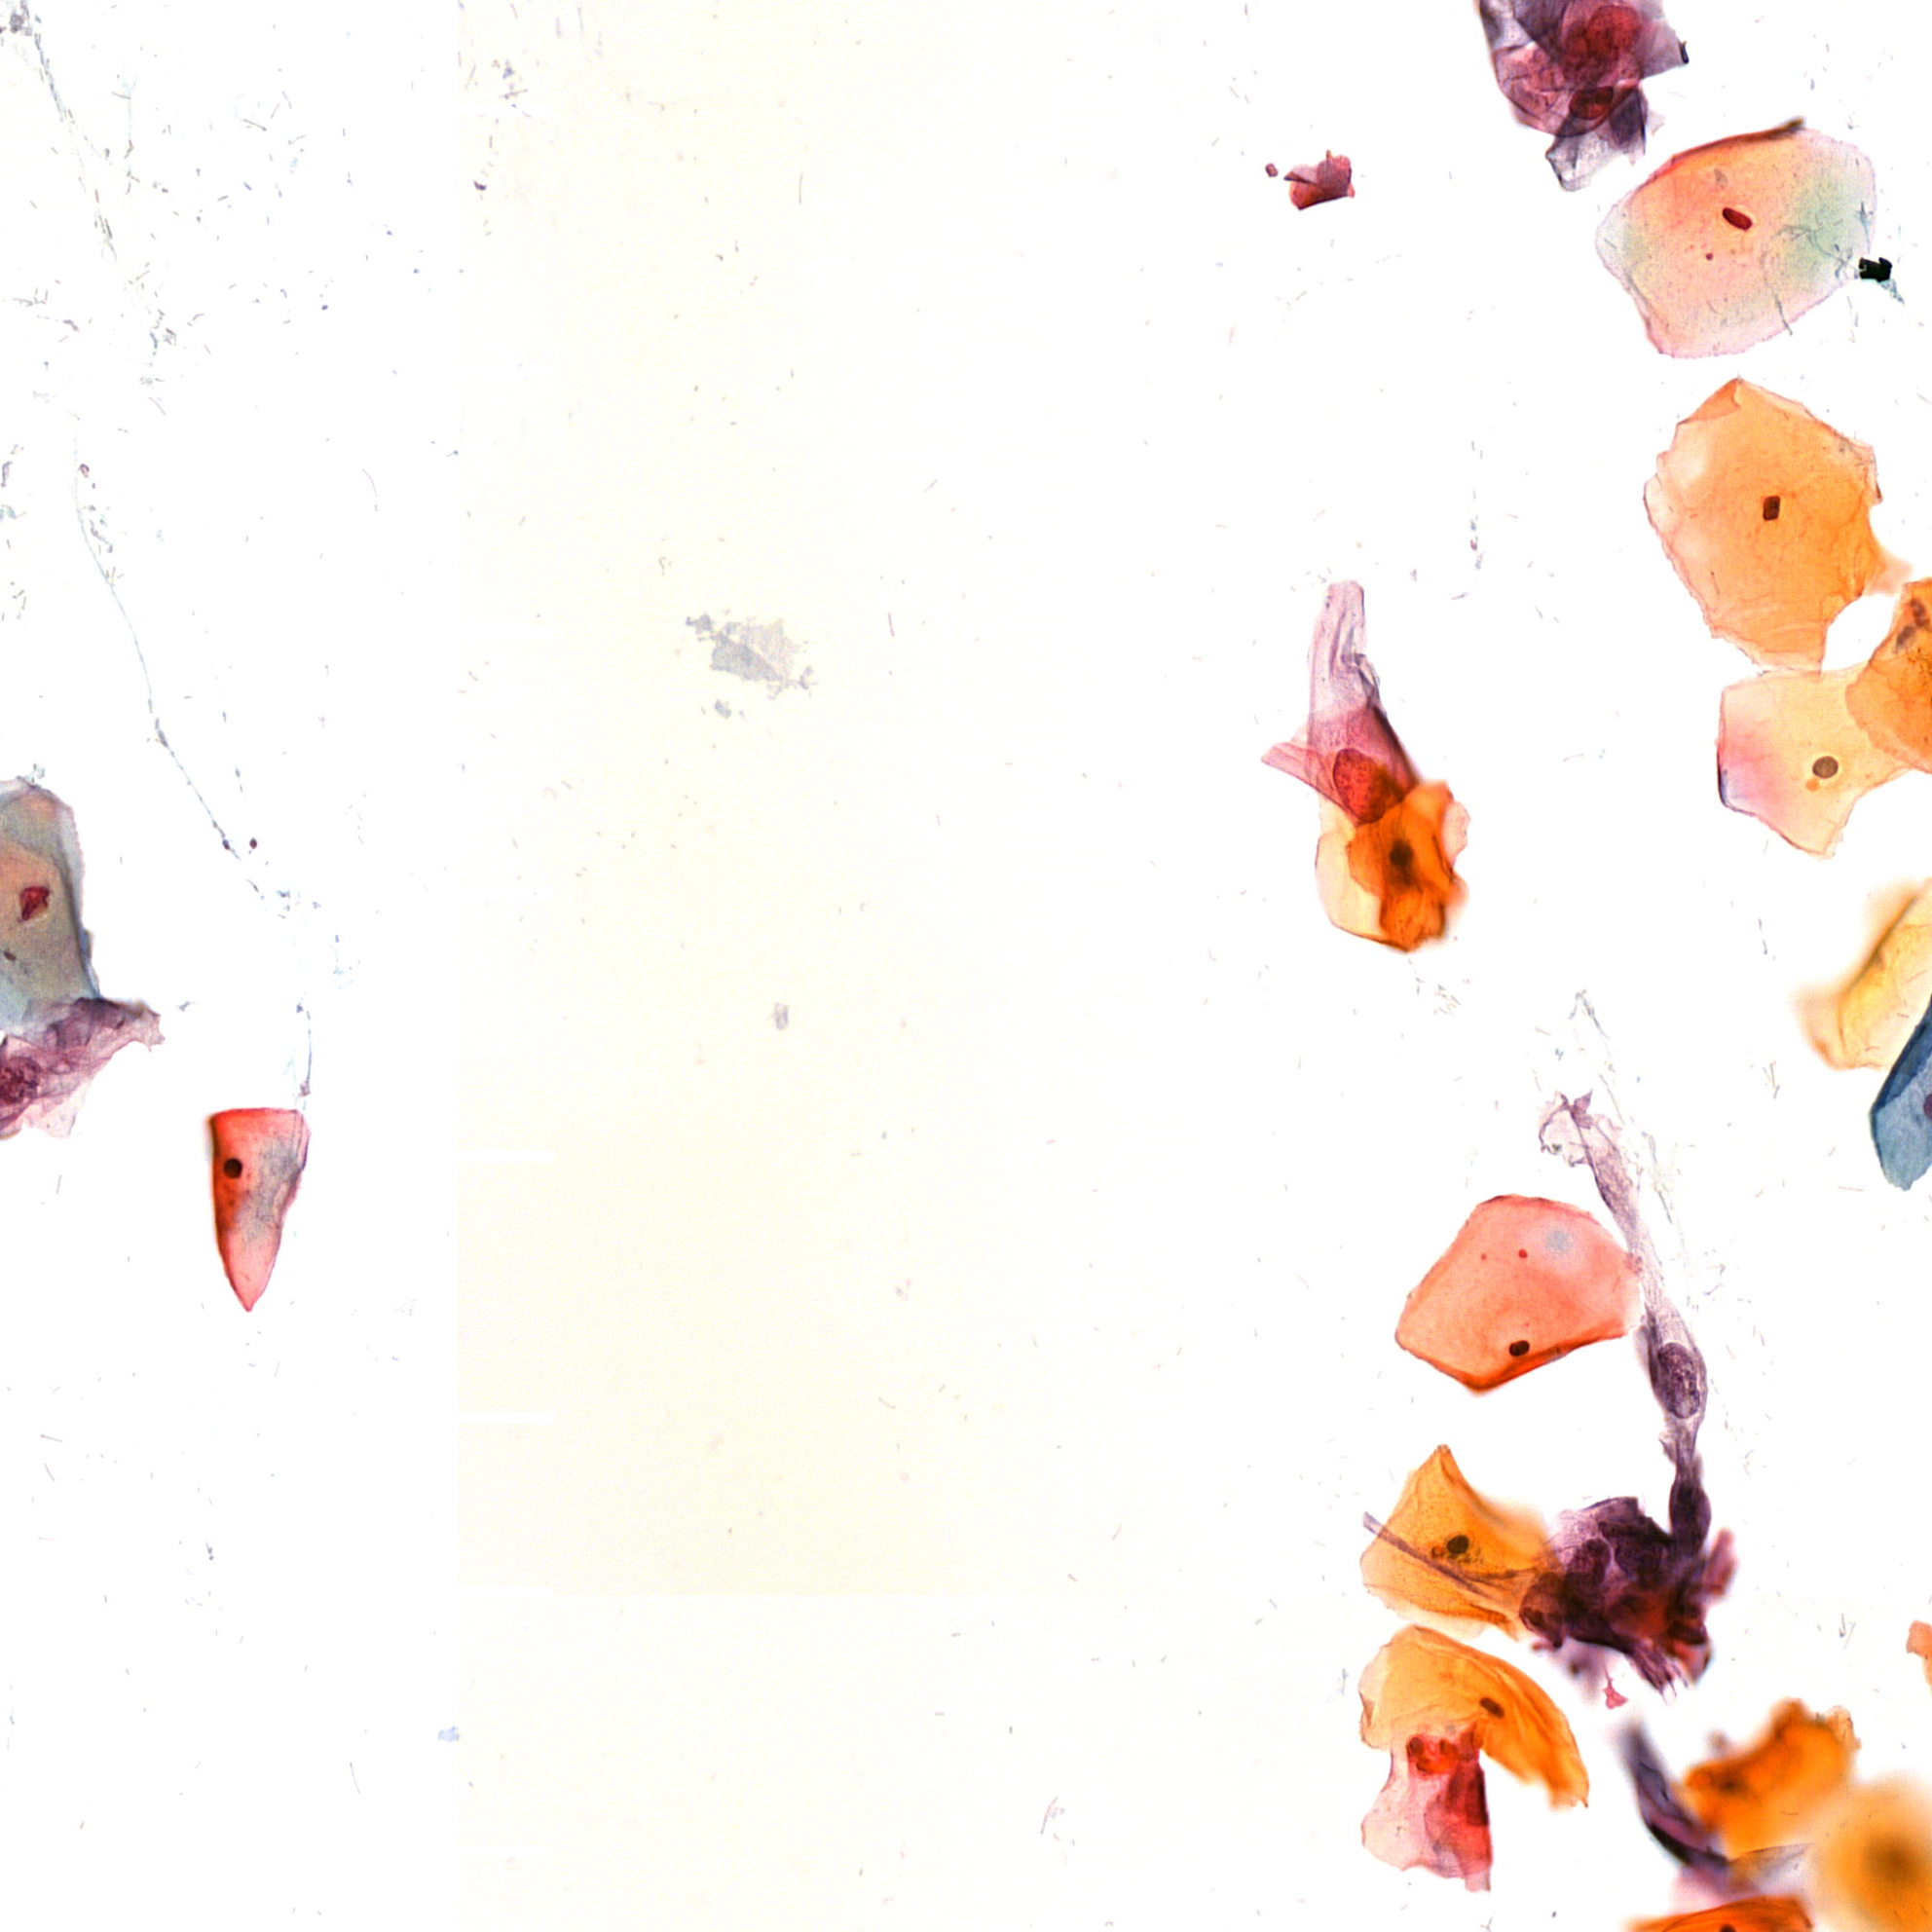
Cervical cytology (conventional smear), Papanicolaou stain.
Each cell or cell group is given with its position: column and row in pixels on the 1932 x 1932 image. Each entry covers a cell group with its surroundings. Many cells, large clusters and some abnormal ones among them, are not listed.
Normal cells (NILM): column 268, row 1218; column 1628, row 1595